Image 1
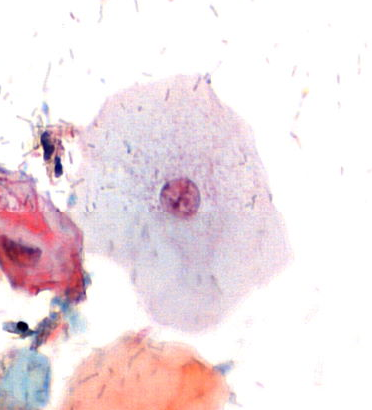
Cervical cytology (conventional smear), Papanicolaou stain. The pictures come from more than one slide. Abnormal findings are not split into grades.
Normal cells (NILM).
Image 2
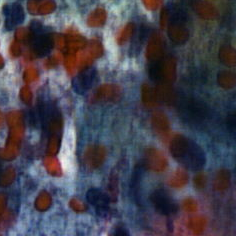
Unsuitable for assessment.
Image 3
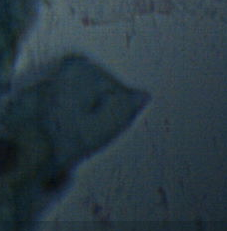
Seen here: unsuitable for assessment.